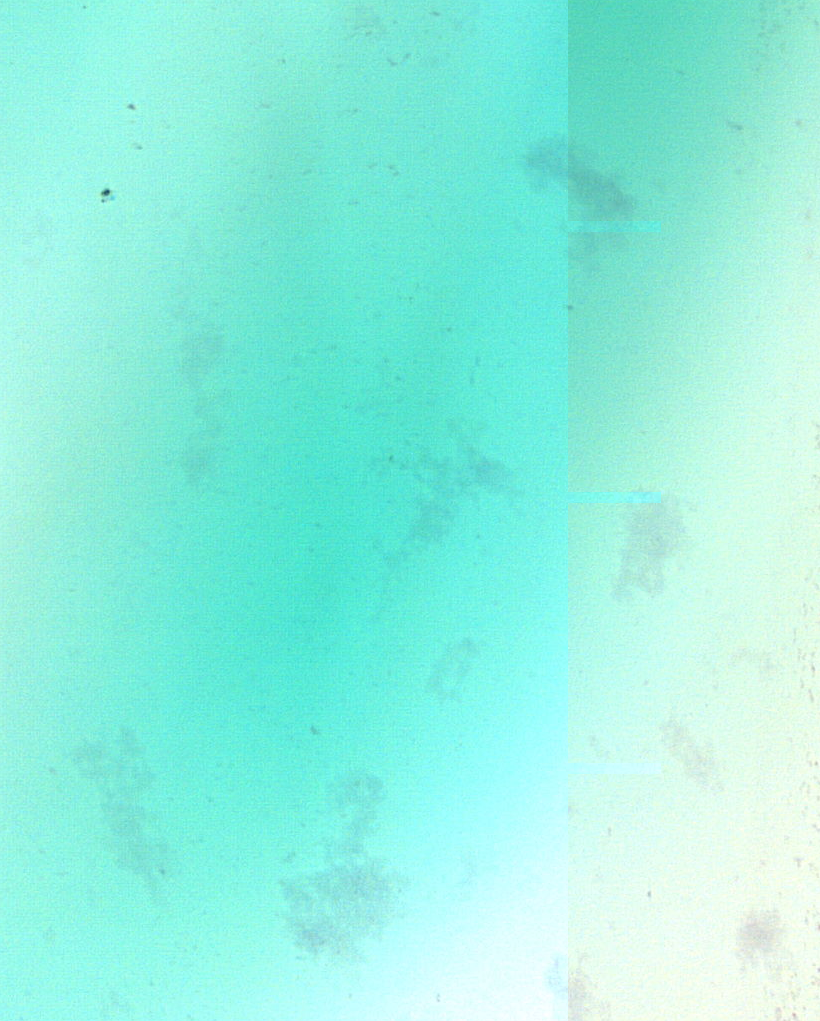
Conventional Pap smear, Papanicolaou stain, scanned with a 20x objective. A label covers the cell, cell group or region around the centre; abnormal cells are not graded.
Screening result: not suitable for evaluation